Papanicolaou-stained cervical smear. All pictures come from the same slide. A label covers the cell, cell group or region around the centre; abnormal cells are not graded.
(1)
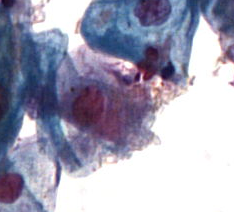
Screening result: abnormal epithelial cells
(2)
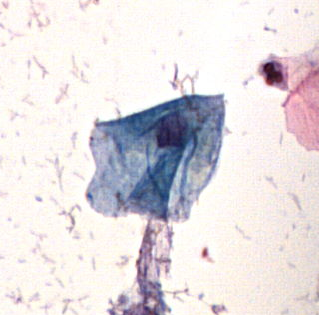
Screening result: normal, NILM
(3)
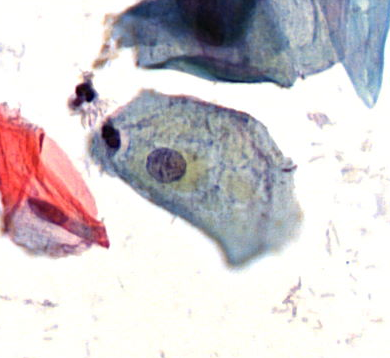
Screening result: not interpretable
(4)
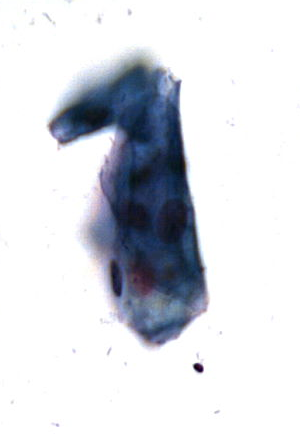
Screening result: not interpretable
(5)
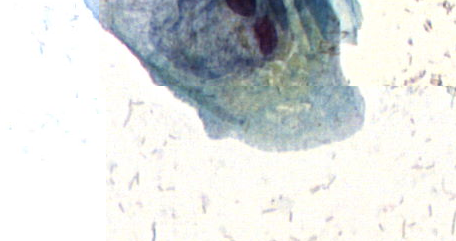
Screening result: not interpretable
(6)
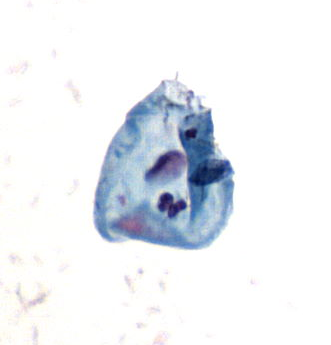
Screening result: not interpretable